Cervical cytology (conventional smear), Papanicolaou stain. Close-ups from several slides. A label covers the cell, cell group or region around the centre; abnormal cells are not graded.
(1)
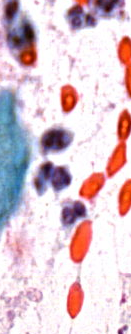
Screening result: not suitable for evaluation
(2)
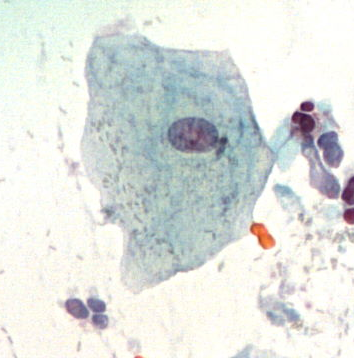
Screening result: negative for intraepithelial lesion or malignancy (NILM)
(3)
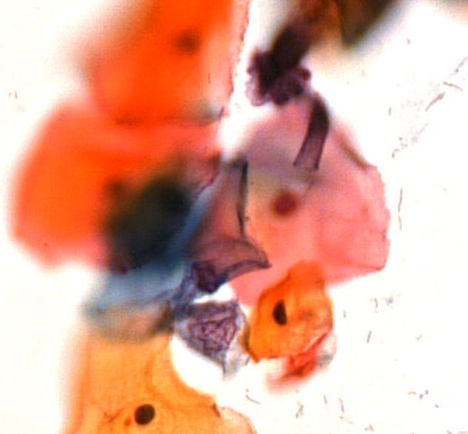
Screening result: negative for intraepithelial lesion or malignancy (NILM)